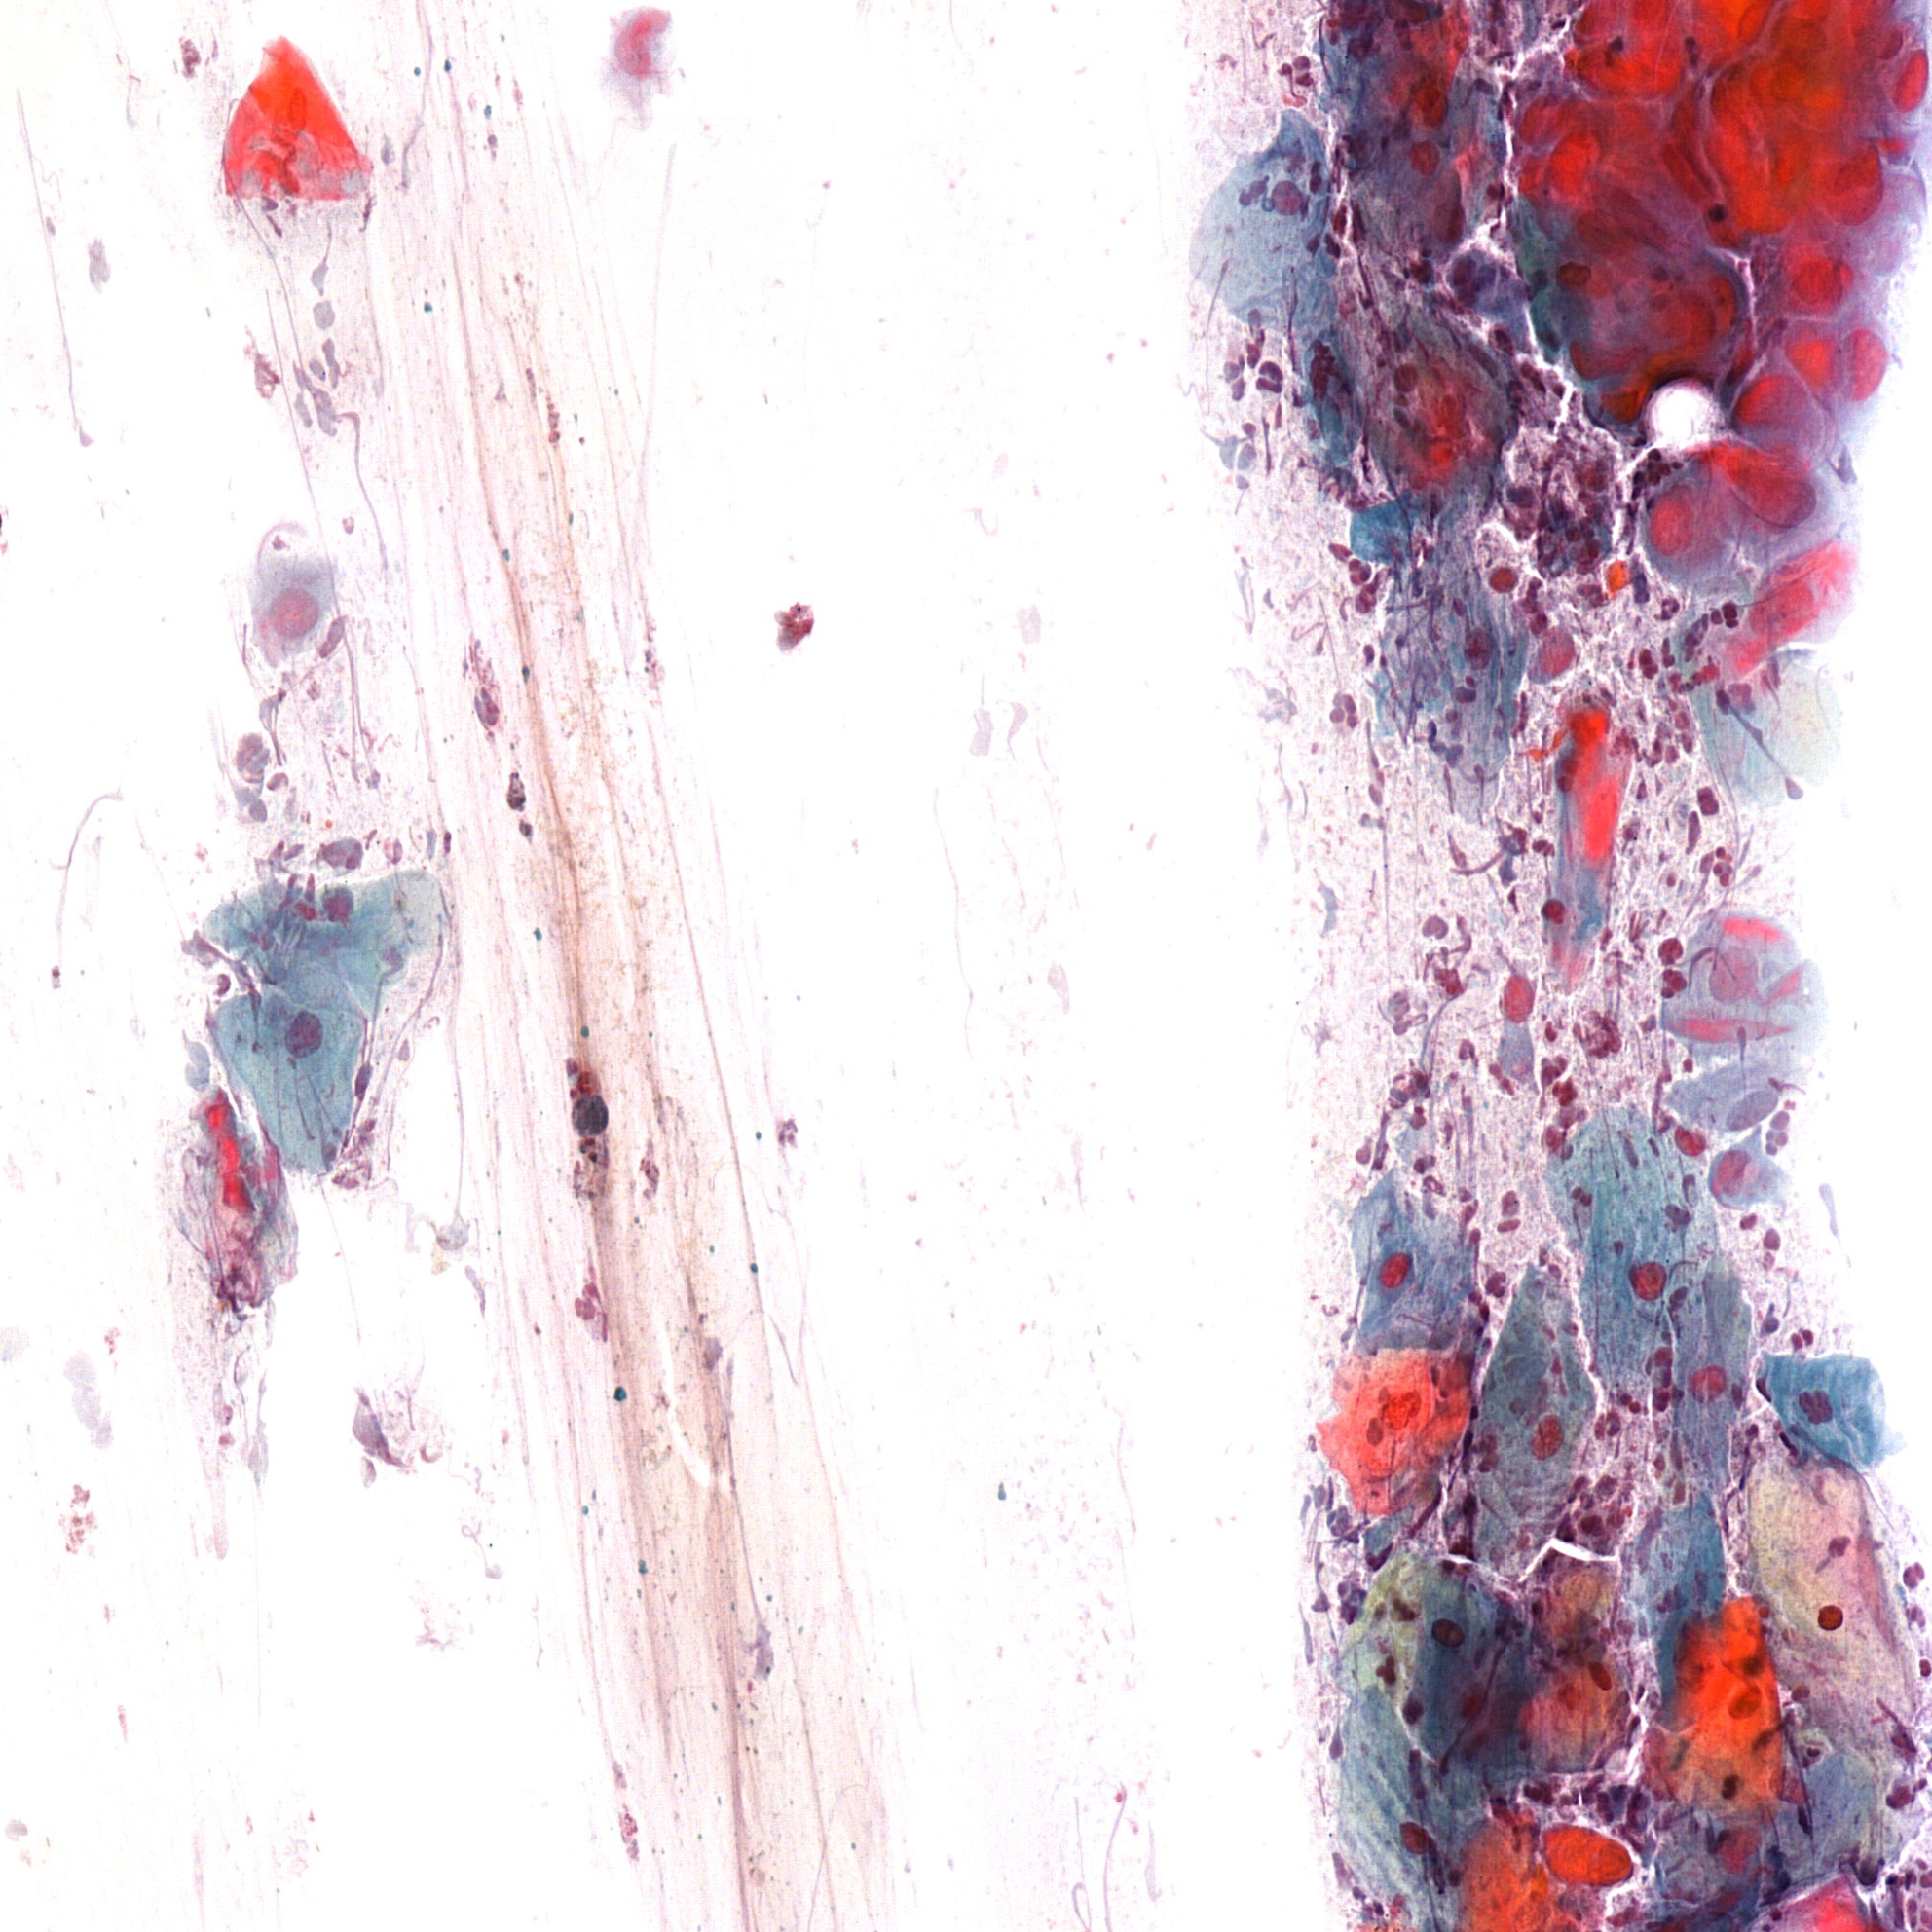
Papanicolaou-stained cervical smear.
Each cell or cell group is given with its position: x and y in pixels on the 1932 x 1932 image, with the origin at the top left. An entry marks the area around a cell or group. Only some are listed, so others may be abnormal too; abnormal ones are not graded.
- x=1271, y=230: negative for intraepithelial lesion or malignancy (NILM)
- x=1649, y=1258: negative for intraepithelial lesion or malignancy (NILM)
- x=1417, y=1274: negative for intraepithelial lesion or malignancy (NILM)